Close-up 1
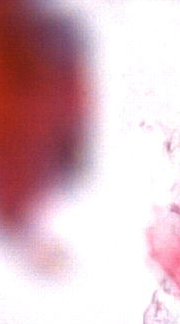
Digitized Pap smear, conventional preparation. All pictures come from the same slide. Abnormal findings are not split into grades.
Screening result: not suitable for evaluation
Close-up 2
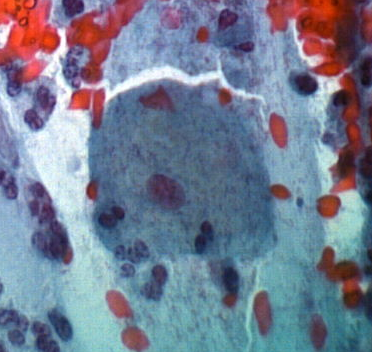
Screening result: normal, NILM
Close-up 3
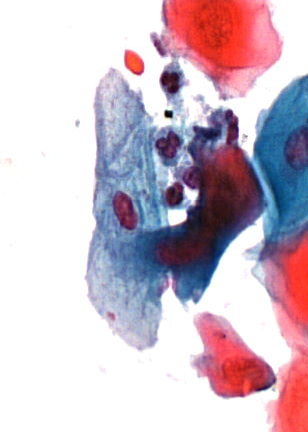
Screening result: normal, NILM
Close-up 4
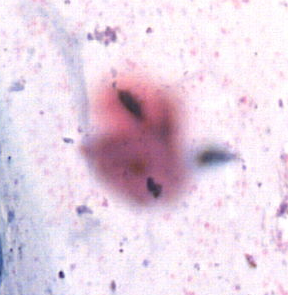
Screening result: not suitable for evaluation
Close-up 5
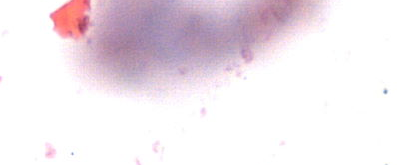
Screening result: not suitable for evaluation
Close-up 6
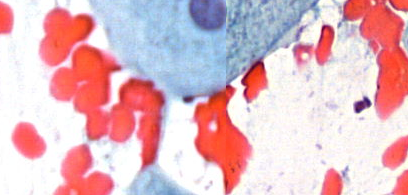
Screening result: not suitable for evaluation